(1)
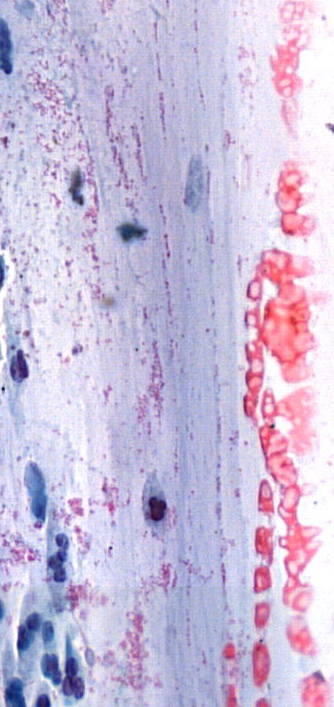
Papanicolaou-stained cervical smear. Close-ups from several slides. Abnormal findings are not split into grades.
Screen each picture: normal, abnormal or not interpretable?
Seen here: not suitable for evaluation.
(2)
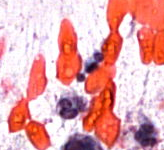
Not suitable for evaluation.
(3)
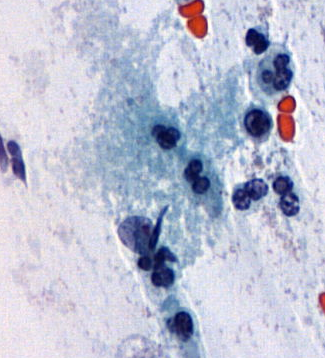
Seen here: not suitable for evaluation.